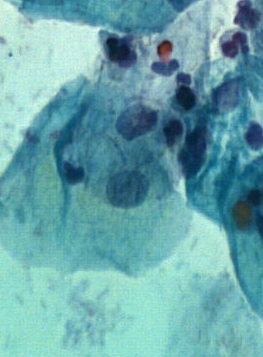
Cervical cytology (conventional smear), Papanicolaou stain.
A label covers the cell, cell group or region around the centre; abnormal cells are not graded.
Interpretation: no epithelial abnormality (NILM).